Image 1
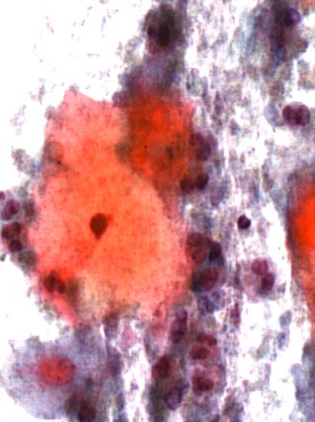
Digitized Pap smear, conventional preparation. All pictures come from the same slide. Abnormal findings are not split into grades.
Normal, NILM.
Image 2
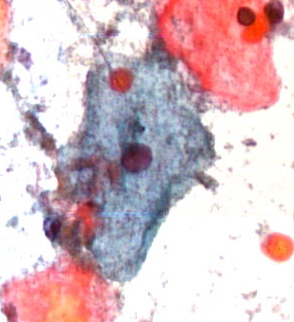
Normal, NILM.
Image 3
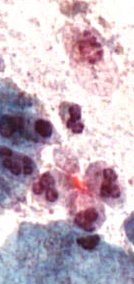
Not suitable for evaluation.
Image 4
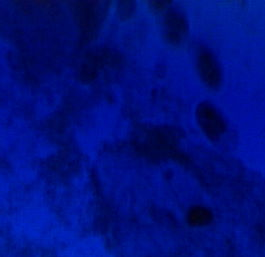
Interpretation: not suitable for evaluation.
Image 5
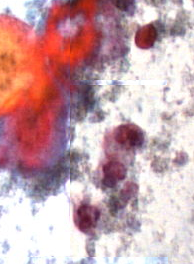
Seen here: not suitable for evaluation.
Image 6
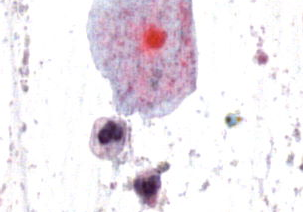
Read as not suitable for evaluation.